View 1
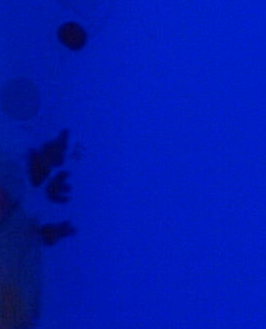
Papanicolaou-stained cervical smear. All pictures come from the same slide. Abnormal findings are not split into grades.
{"screening_result": "not interpretable"}
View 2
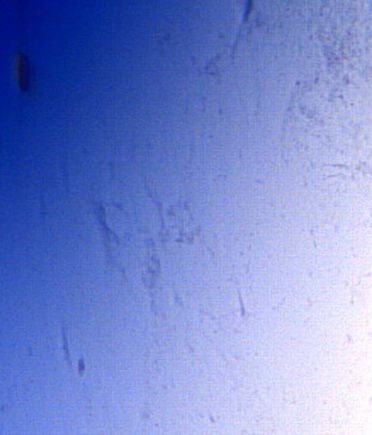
{"screening_result": "not interpretable"}
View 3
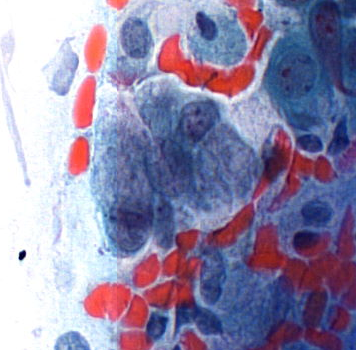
{"screening_result": "normal cells (NILM)"}
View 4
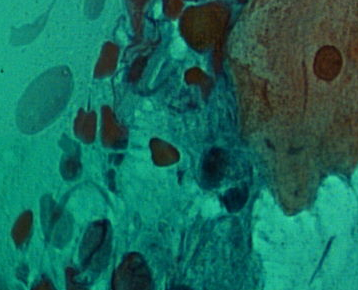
{"screening_result": "normal cells (NILM)"}
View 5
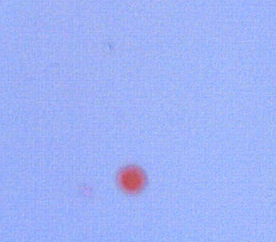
{"screening_result": "not interpretable"}
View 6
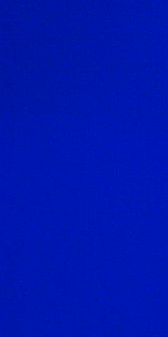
{"screening_result": "not interpretable"}
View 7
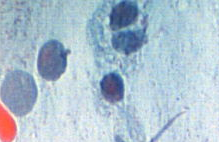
{"screening_result": "normal cells (NILM)"}
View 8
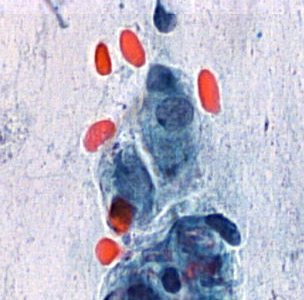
{"screening_result": "normal cells (NILM)"}